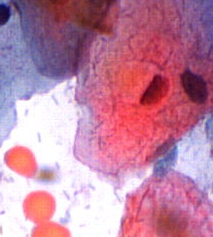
Cervical cytology (conventional smear), Papanicolaou stain.
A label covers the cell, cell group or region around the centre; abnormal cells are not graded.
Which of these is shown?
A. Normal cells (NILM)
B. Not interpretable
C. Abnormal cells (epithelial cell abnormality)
B. Not interpretable